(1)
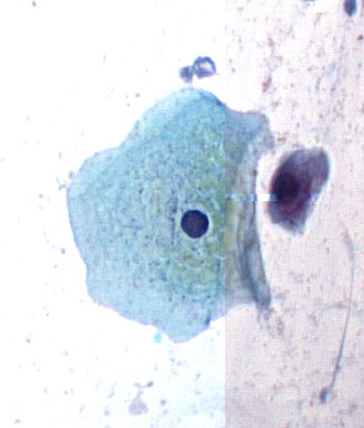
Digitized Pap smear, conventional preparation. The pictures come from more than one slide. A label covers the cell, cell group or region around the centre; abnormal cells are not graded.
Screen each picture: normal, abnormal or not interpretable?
Read as normal cells (NILM).
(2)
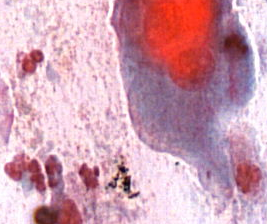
Normal cells (NILM).
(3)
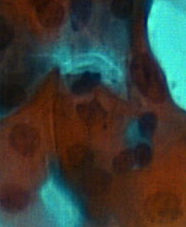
Seen here: normal cells (NILM).
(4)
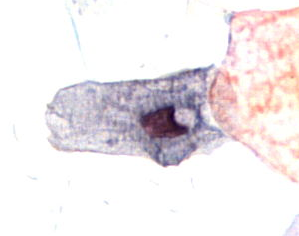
Seen here: normal cells (NILM).
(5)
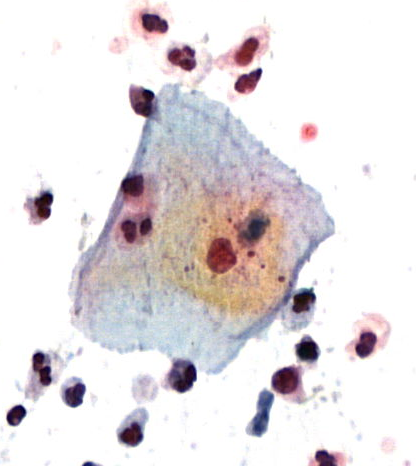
Seen here: normal cells (NILM).